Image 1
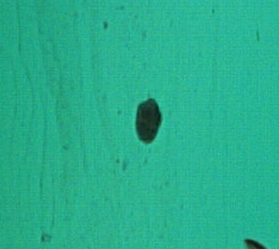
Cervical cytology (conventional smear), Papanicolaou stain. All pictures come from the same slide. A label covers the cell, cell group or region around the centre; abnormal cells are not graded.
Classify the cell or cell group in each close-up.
Seen here: not suitable for evaluation.
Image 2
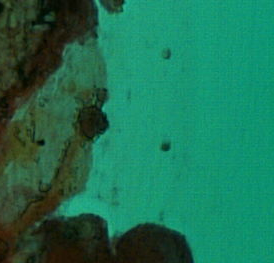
Read as not suitable for evaluation.
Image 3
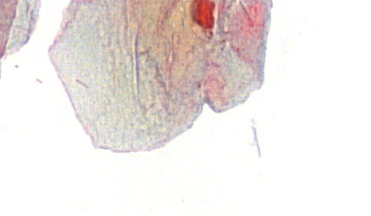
Seen here: not suitable for evaluation.
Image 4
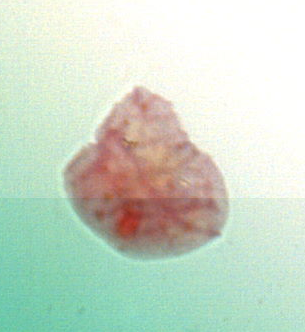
Interpretation: not suitable for evaluation.
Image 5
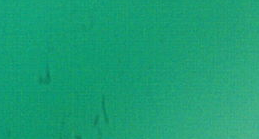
Seen here: not suitable for evaluation.
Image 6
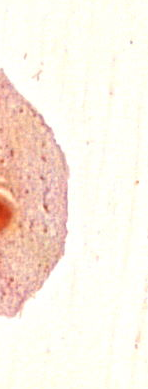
Not suitable for evaluation.
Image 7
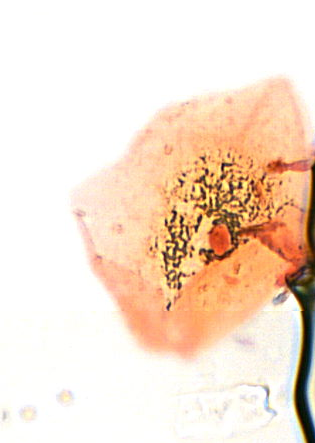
Not suitable for evaluation.
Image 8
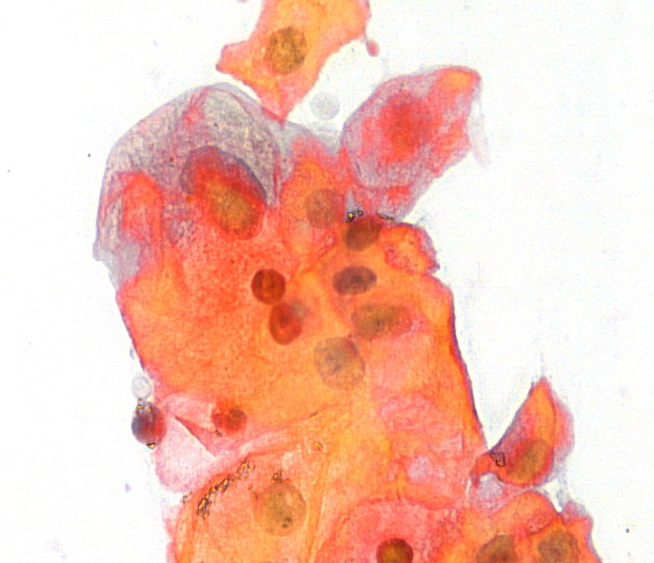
Read as abnormal cells (epithelial cell abnormality).